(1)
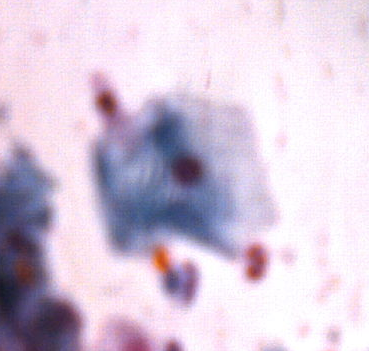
Digitized Pap smear, conventional preparation.
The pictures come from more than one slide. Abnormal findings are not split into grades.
Unsuitable for assessment.
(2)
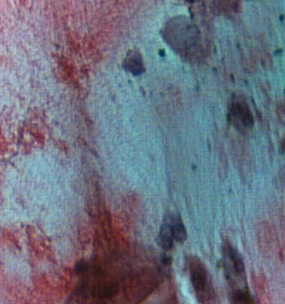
Read as unsuitable for assessment.
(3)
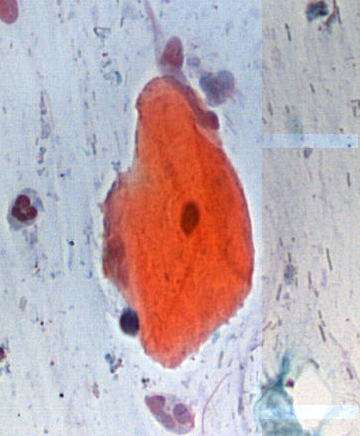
Interpretation: normal, NILM.
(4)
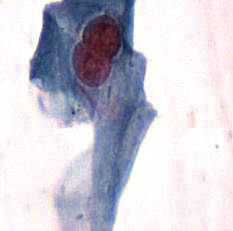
Interpretation: normal, NILM.
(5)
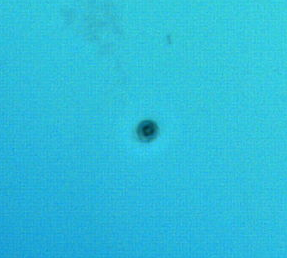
Classified as unsuitable for assessment.